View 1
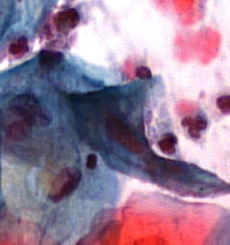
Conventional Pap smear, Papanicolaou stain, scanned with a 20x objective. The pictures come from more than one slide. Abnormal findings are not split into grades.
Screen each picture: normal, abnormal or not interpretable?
Classified as normal, NILM.
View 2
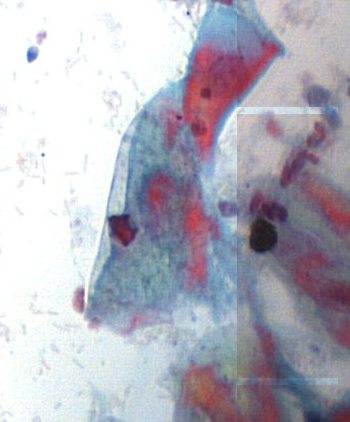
Interpretation: unsuitable for assessment.
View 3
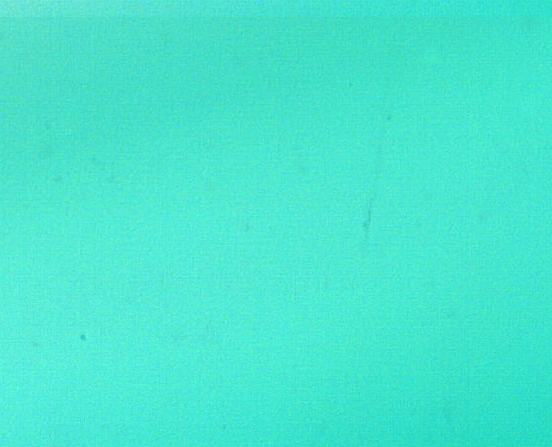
Classified as unsuitable for assessment.
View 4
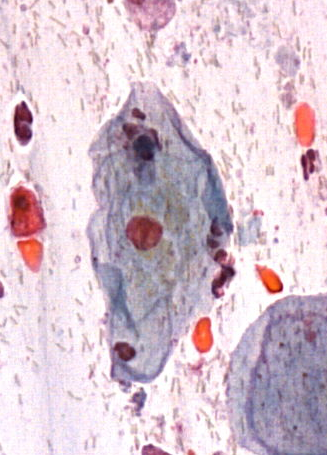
Interpretation: normal, NILM.
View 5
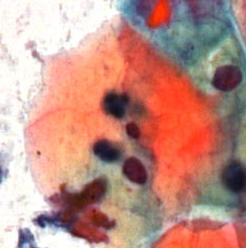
Read as unsuitable for assessment.